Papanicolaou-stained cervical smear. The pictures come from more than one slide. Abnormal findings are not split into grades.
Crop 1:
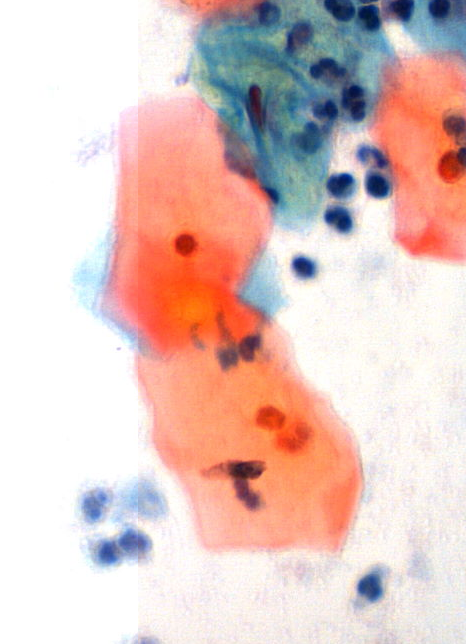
Interpretation: negative for intraepithelial lesion or malignancy (NILM).
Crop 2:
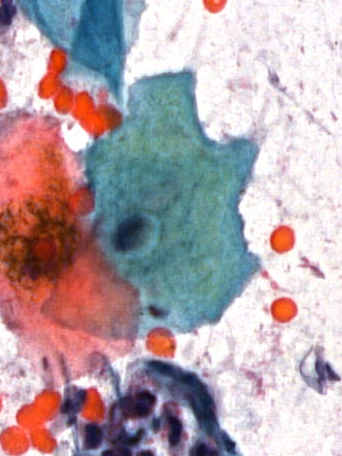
Interpretation: negative for intraepithelial lesion or malignancy (NILM).
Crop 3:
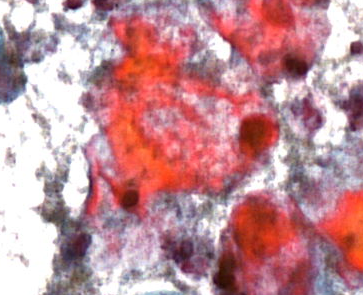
Seen here: not interpretable.